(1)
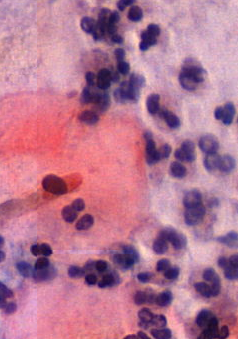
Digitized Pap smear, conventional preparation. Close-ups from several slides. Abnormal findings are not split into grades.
{"screening_result": "normal cells (NILM)"}
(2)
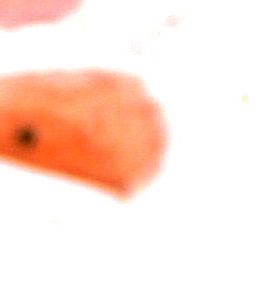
{"screening_result": "normal cells (NILM)"}
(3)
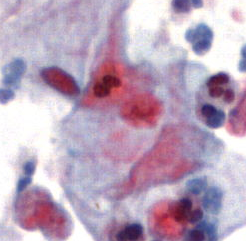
{"screening_result": "not interpretable"}
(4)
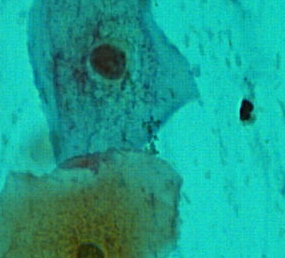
{"screening_result": "normal cells (NILM)"}
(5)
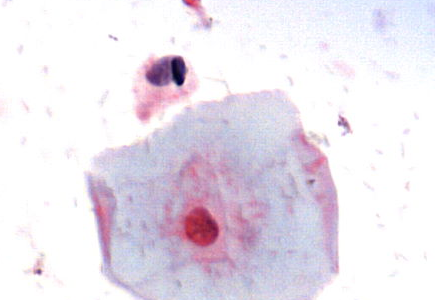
{"screening_result": "normal cells (NILM)"}